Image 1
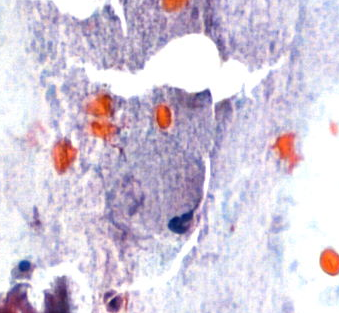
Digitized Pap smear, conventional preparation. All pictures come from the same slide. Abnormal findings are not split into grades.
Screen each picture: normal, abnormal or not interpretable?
Read as epithelial cell abnormality.
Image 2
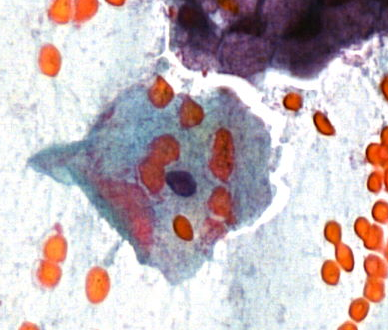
Read as normal cells (NILM).
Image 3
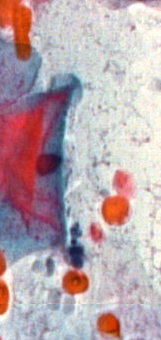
Normal cells (NILM).
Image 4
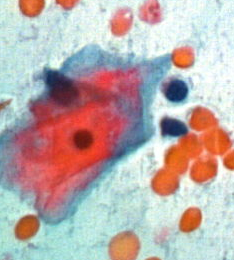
Read as normal cells (NILM).
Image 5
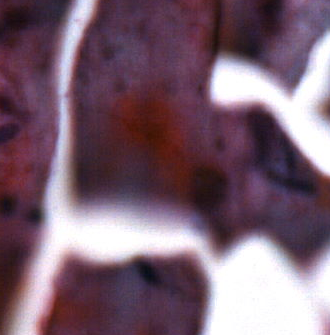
Seen here: not interpretable.
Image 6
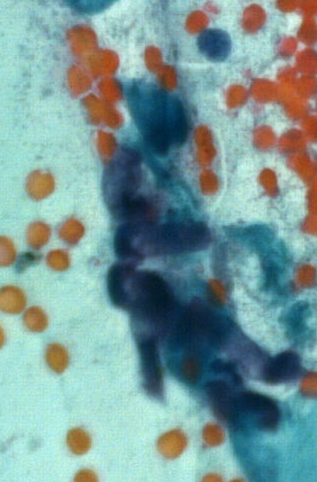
Seen here: not interpretable.
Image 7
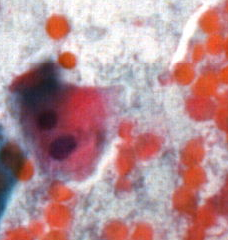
Interpretation: normal cells (NILM).
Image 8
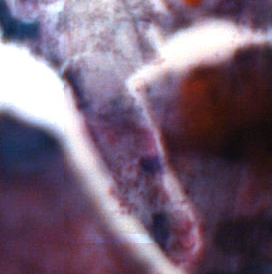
Read as not interpretable.